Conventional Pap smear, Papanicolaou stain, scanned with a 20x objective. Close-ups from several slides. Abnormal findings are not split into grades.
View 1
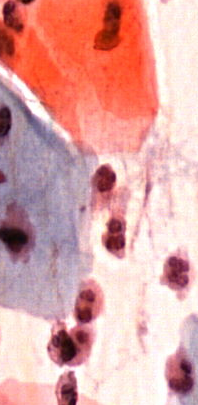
Read as unsuitable for assessment.
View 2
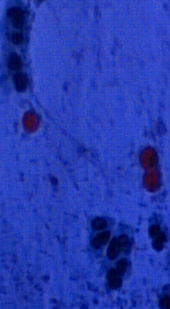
Classified as unsuitable for assessment.
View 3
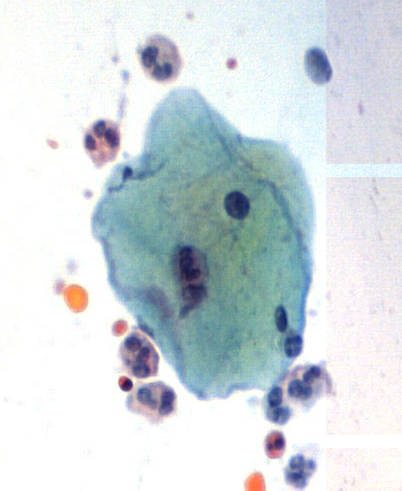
No epithelial abnormality (NILM).
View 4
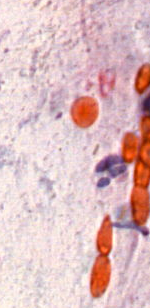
Unsuitable for assessment.